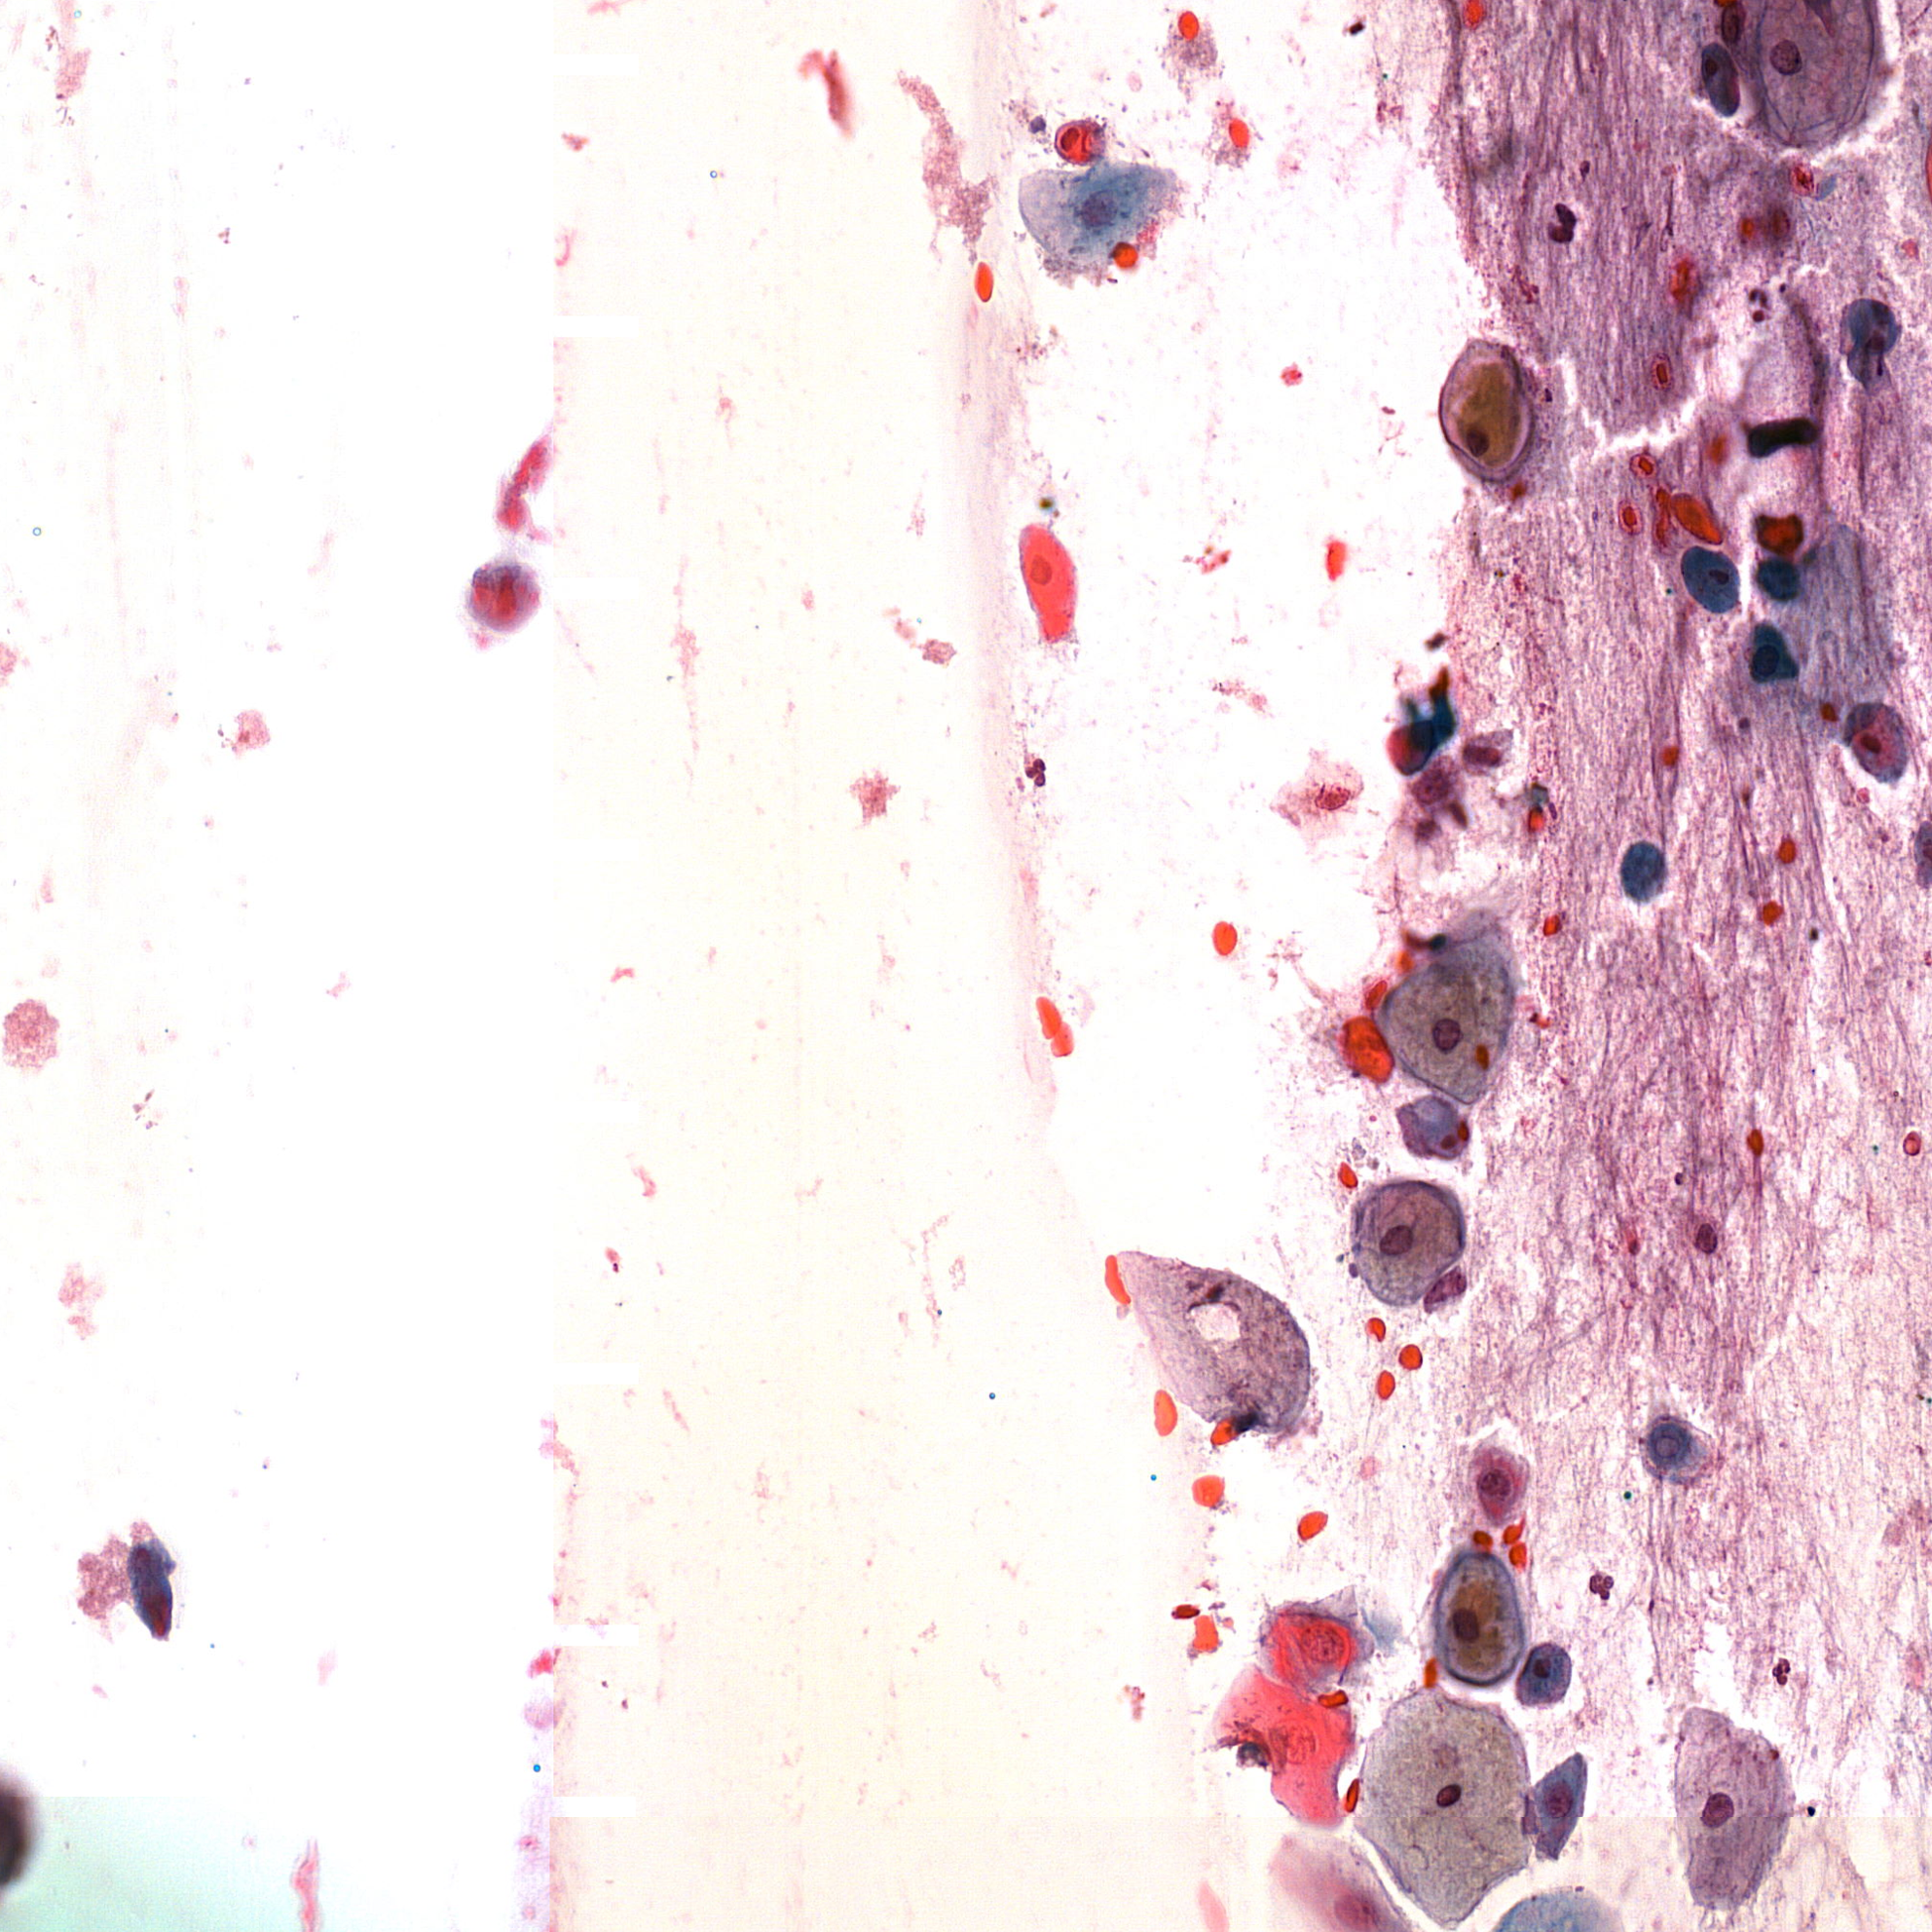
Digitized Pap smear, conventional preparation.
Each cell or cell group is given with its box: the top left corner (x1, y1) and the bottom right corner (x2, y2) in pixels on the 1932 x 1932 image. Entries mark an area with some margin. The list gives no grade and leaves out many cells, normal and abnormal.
Abnormal cells (epithelial cell abnormality): x1=1131, y1=1519, x2=1609, y2=1932
Normal, NILM: x1=1345, y1=1363, x2=1638, y2=1769